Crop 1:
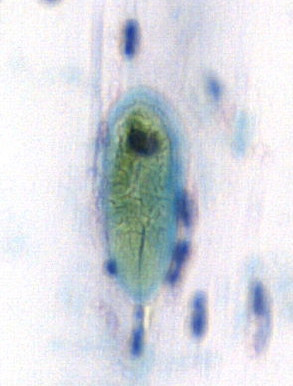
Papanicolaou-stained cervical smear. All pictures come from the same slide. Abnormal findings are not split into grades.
Not interpretable.
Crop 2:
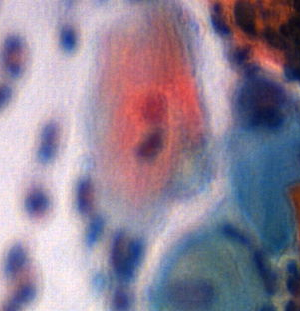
Seen here: not interpretable.
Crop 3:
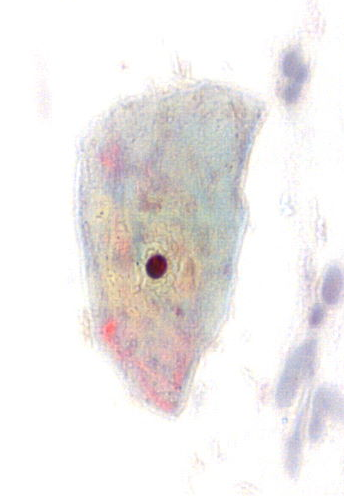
Seen here: not interpretable.
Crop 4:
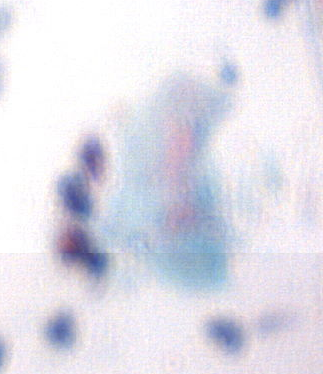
Not interpretable.
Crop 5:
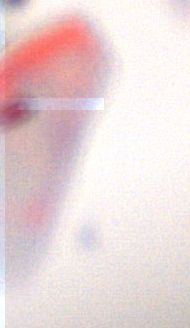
Read as not interpretable.
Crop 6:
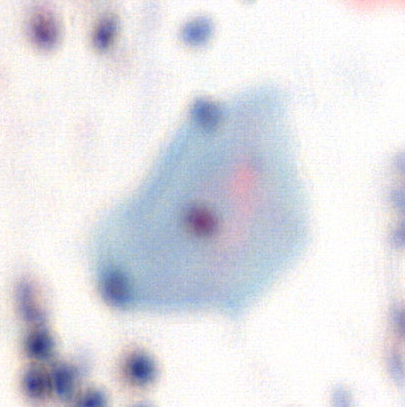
Not interpretable.